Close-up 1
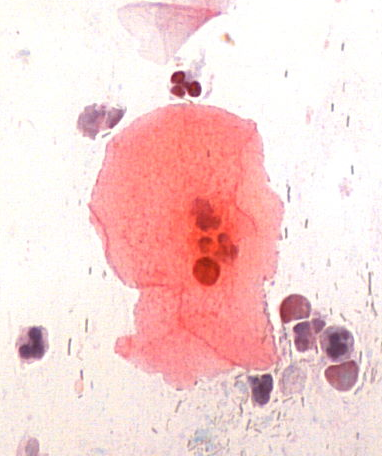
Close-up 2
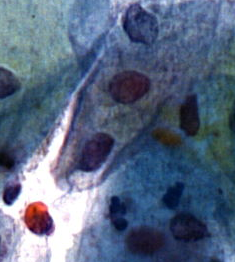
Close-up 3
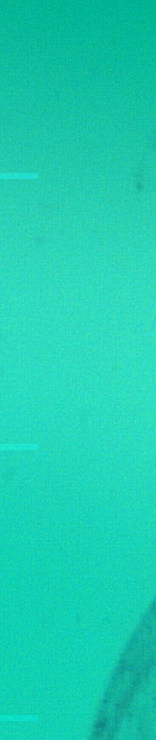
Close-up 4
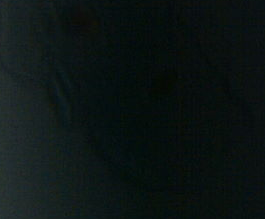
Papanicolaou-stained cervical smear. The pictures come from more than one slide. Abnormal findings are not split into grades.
Close-up 1: negative for intraepithelial lesion or malignancy (NILM)
Close-up 2: abnormal epithelial cells
Close-up 3: not interpretable
Close-up 4: not interpretable